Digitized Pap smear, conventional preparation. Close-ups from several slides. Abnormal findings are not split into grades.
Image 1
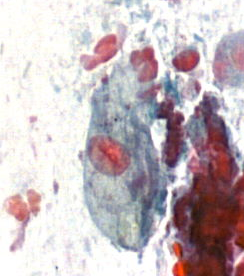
Screening result: normal cells (NILM)
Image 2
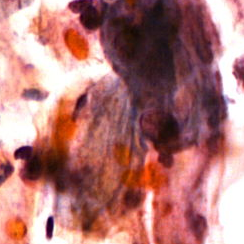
Screening result: not suitable for evaluation
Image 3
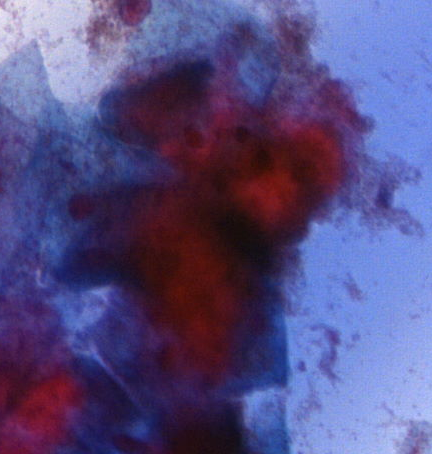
Screening result: not suitable for evaluation
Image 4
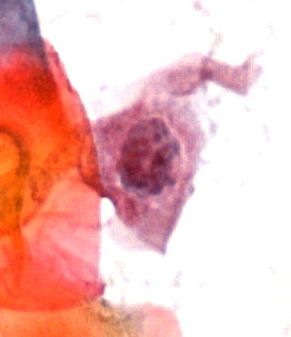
Screening result: abnormal epithelial cells
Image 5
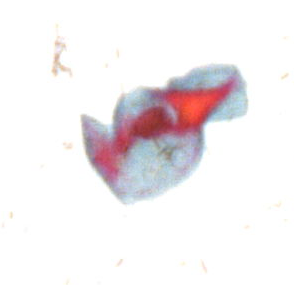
Screening result: not suitable for evaluation